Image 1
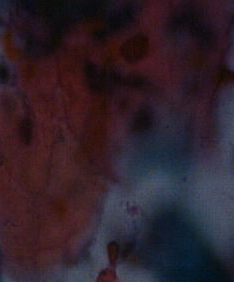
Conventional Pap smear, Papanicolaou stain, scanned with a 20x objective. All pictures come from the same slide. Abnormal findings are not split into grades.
Read as unsuitable for assessment.
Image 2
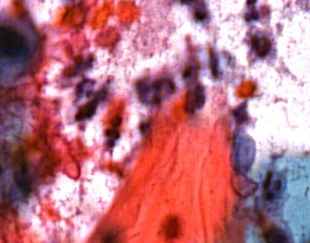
Interpretation: unsuitable for assessment.